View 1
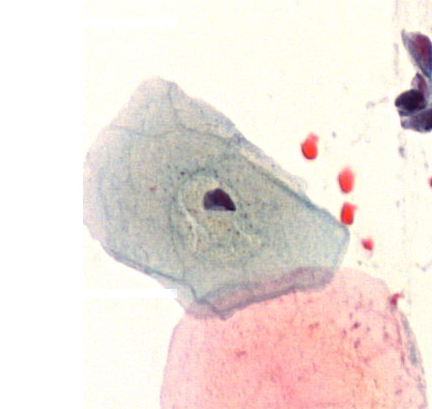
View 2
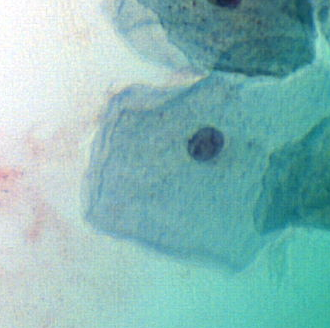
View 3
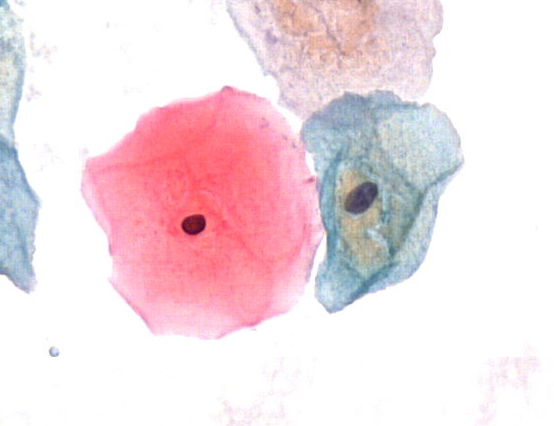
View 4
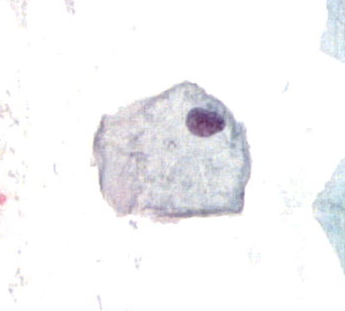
Papanicolaou-stained cervical smear.
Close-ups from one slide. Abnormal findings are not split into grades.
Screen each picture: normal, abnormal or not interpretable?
View 1: normal, NILM
View 2: normal, NILM
View 3: normal, NILM
View 4: normal, NILM